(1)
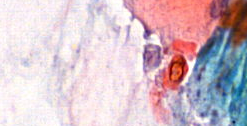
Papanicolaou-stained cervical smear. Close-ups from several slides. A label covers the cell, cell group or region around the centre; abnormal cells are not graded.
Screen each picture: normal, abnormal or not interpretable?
Interpretation: unsuitable for assessment.
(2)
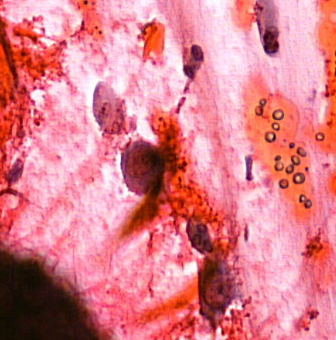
Seen here: unsuitable for assessment.
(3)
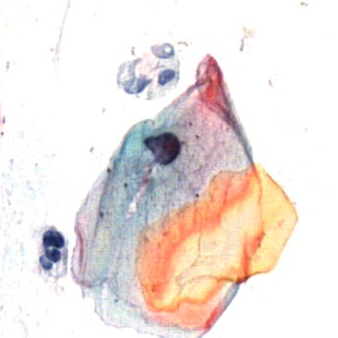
Interpretation: no epithelial abnormality (NILM).
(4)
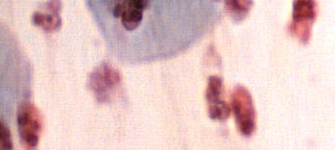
Read as unsuitable for assessment.